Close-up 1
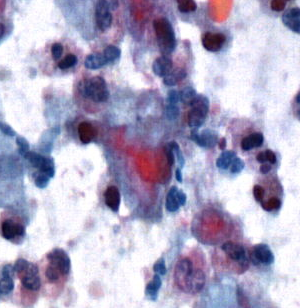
Digitized Pap smear, conventional preparation.
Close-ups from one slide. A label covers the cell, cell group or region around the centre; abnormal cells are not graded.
Screening result: unsuitable for assessment
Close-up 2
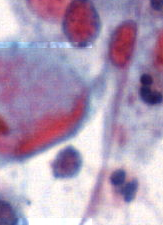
Screening result: unsuitable for assessment
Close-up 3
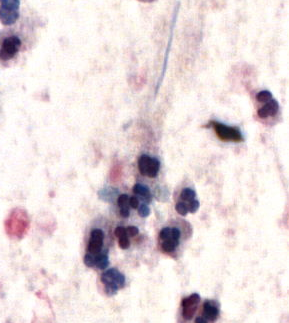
Screening result: unsuitable for assessment
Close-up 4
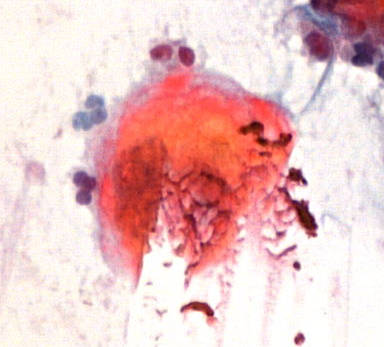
Screening result: unsuitable for assessment
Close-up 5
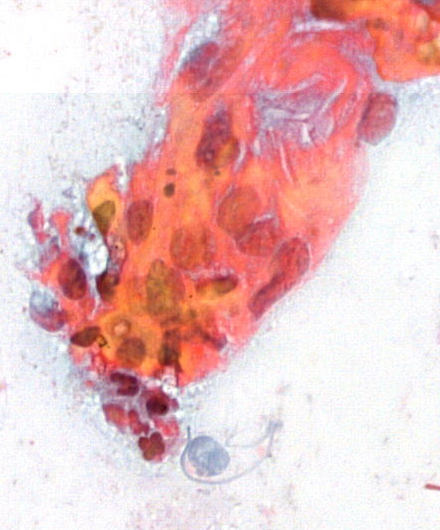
Screening result: abnormal epithelial cells